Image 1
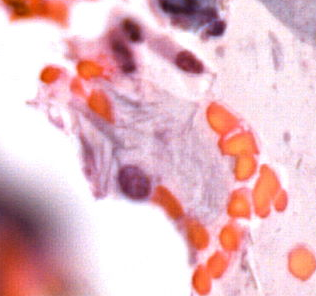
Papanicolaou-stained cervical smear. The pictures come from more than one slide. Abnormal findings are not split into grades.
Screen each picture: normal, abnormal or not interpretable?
Seen here: not interpretable.
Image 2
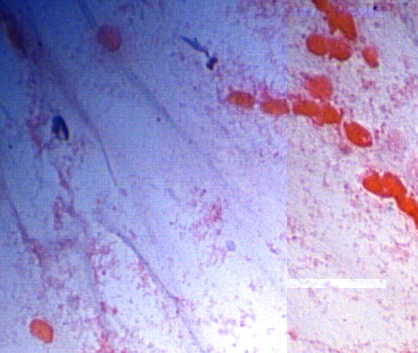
Not interpretable.
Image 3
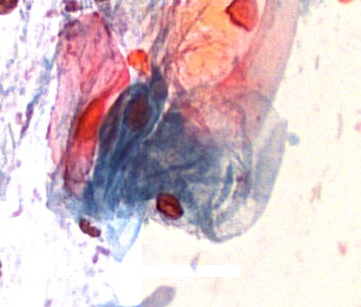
No epithelial abnormality (NILM).